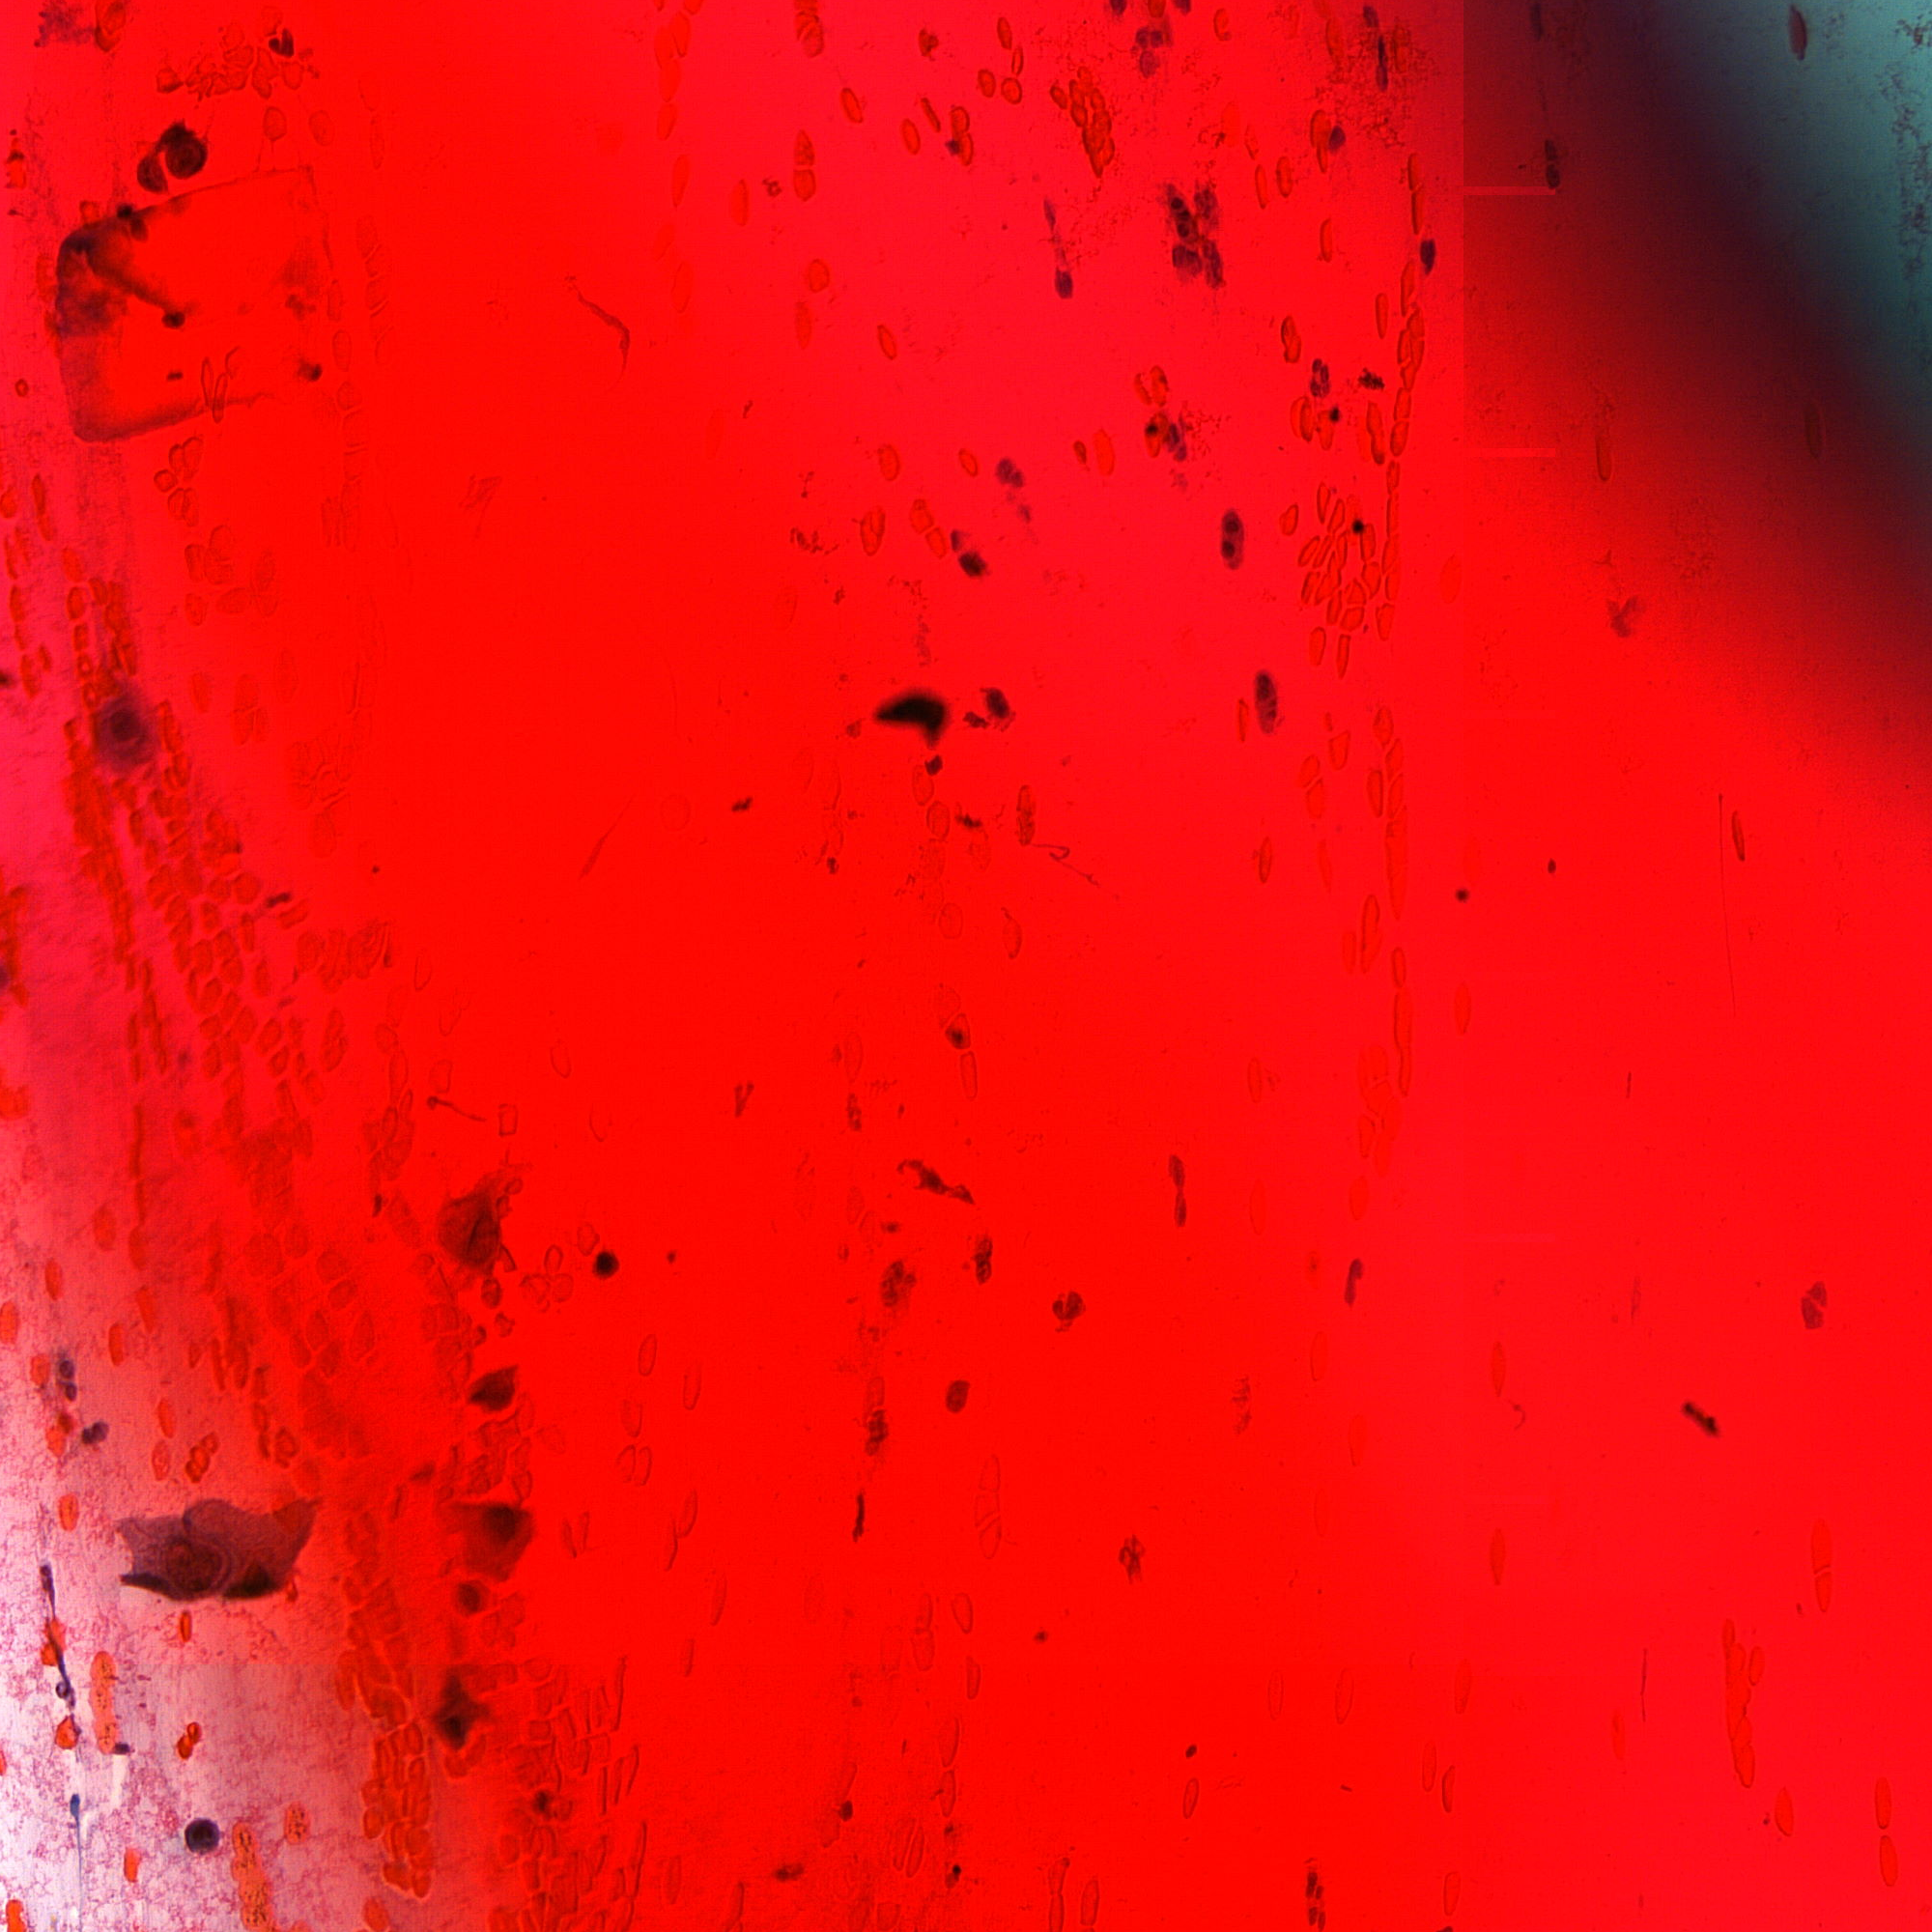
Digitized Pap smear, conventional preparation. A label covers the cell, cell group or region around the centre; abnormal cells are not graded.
Screening result: not suitable for evaluation